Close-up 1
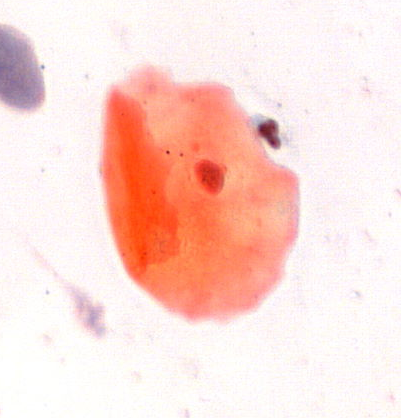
Papanicolaou-stained cervical smear.
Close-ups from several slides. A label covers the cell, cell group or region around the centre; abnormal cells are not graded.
Screening result: normal cells (NILM)
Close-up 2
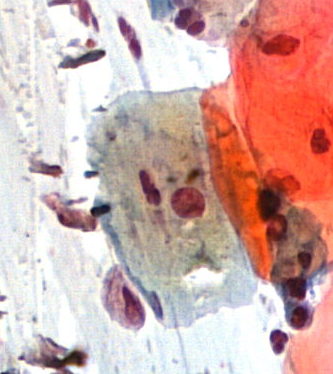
Screening result: normal cells (NILM)
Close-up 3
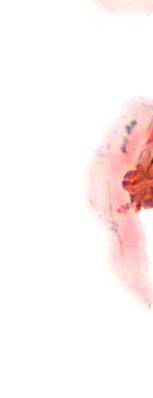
Screening result: unsuitable for assessment
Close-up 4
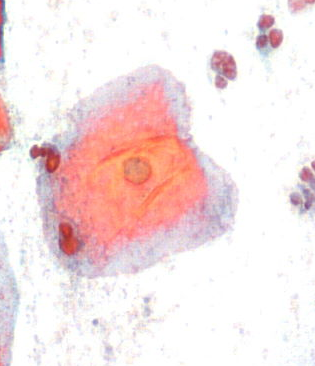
Screening result: normal cells (NILM)
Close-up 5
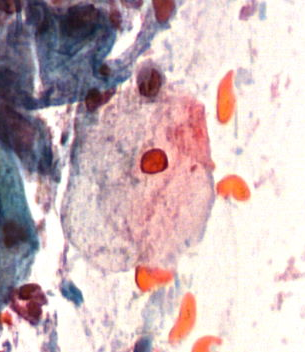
Screening result: normal cells (NILM)
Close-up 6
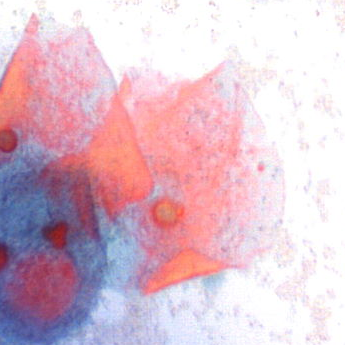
Screening result: unsuitable for assessment